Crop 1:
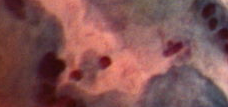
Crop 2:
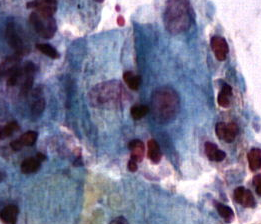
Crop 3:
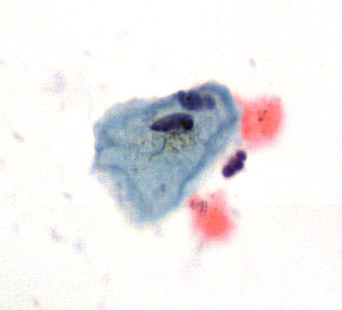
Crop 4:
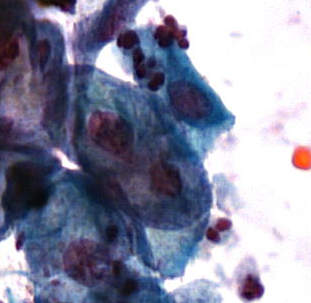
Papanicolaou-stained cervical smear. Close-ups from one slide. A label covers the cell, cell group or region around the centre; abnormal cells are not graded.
Crop 1: not interpretable
Crop 2: abnormal epithelial cells
Crop 3: no epithelial abnormality (NILM)
Crop 4: abnormal epithelial cells